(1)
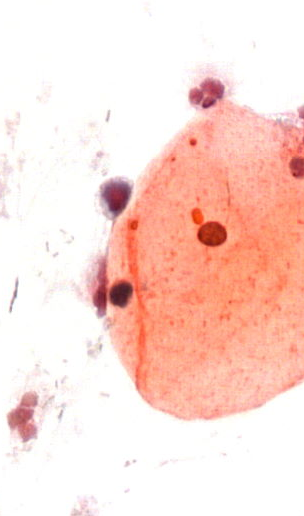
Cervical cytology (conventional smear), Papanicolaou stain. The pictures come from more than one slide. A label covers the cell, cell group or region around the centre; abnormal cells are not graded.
Read as negative for intraepithelial lesion or malignancy (NILM).
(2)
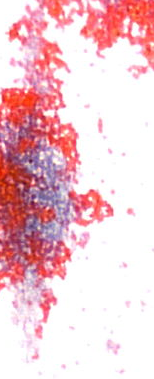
Read as unsuitable for assessment.
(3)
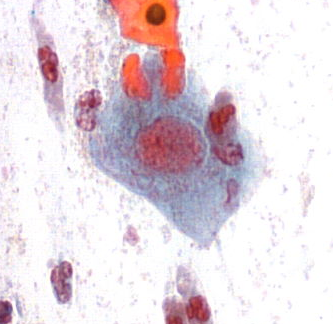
Seen here: abnormal epithelial cells.
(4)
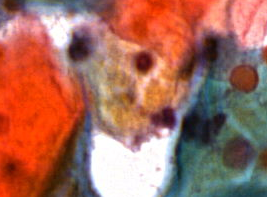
Classified as negative for intraepithelial lesion or malignancy (NILM).
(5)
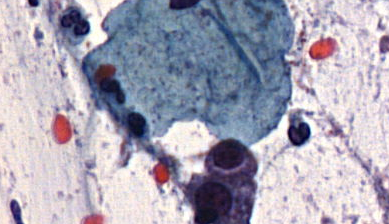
Interpretation: unsuitable for assessment.
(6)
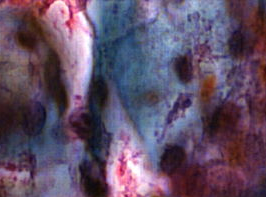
Negative for intraepithelial lesion or malignancy (NILM).